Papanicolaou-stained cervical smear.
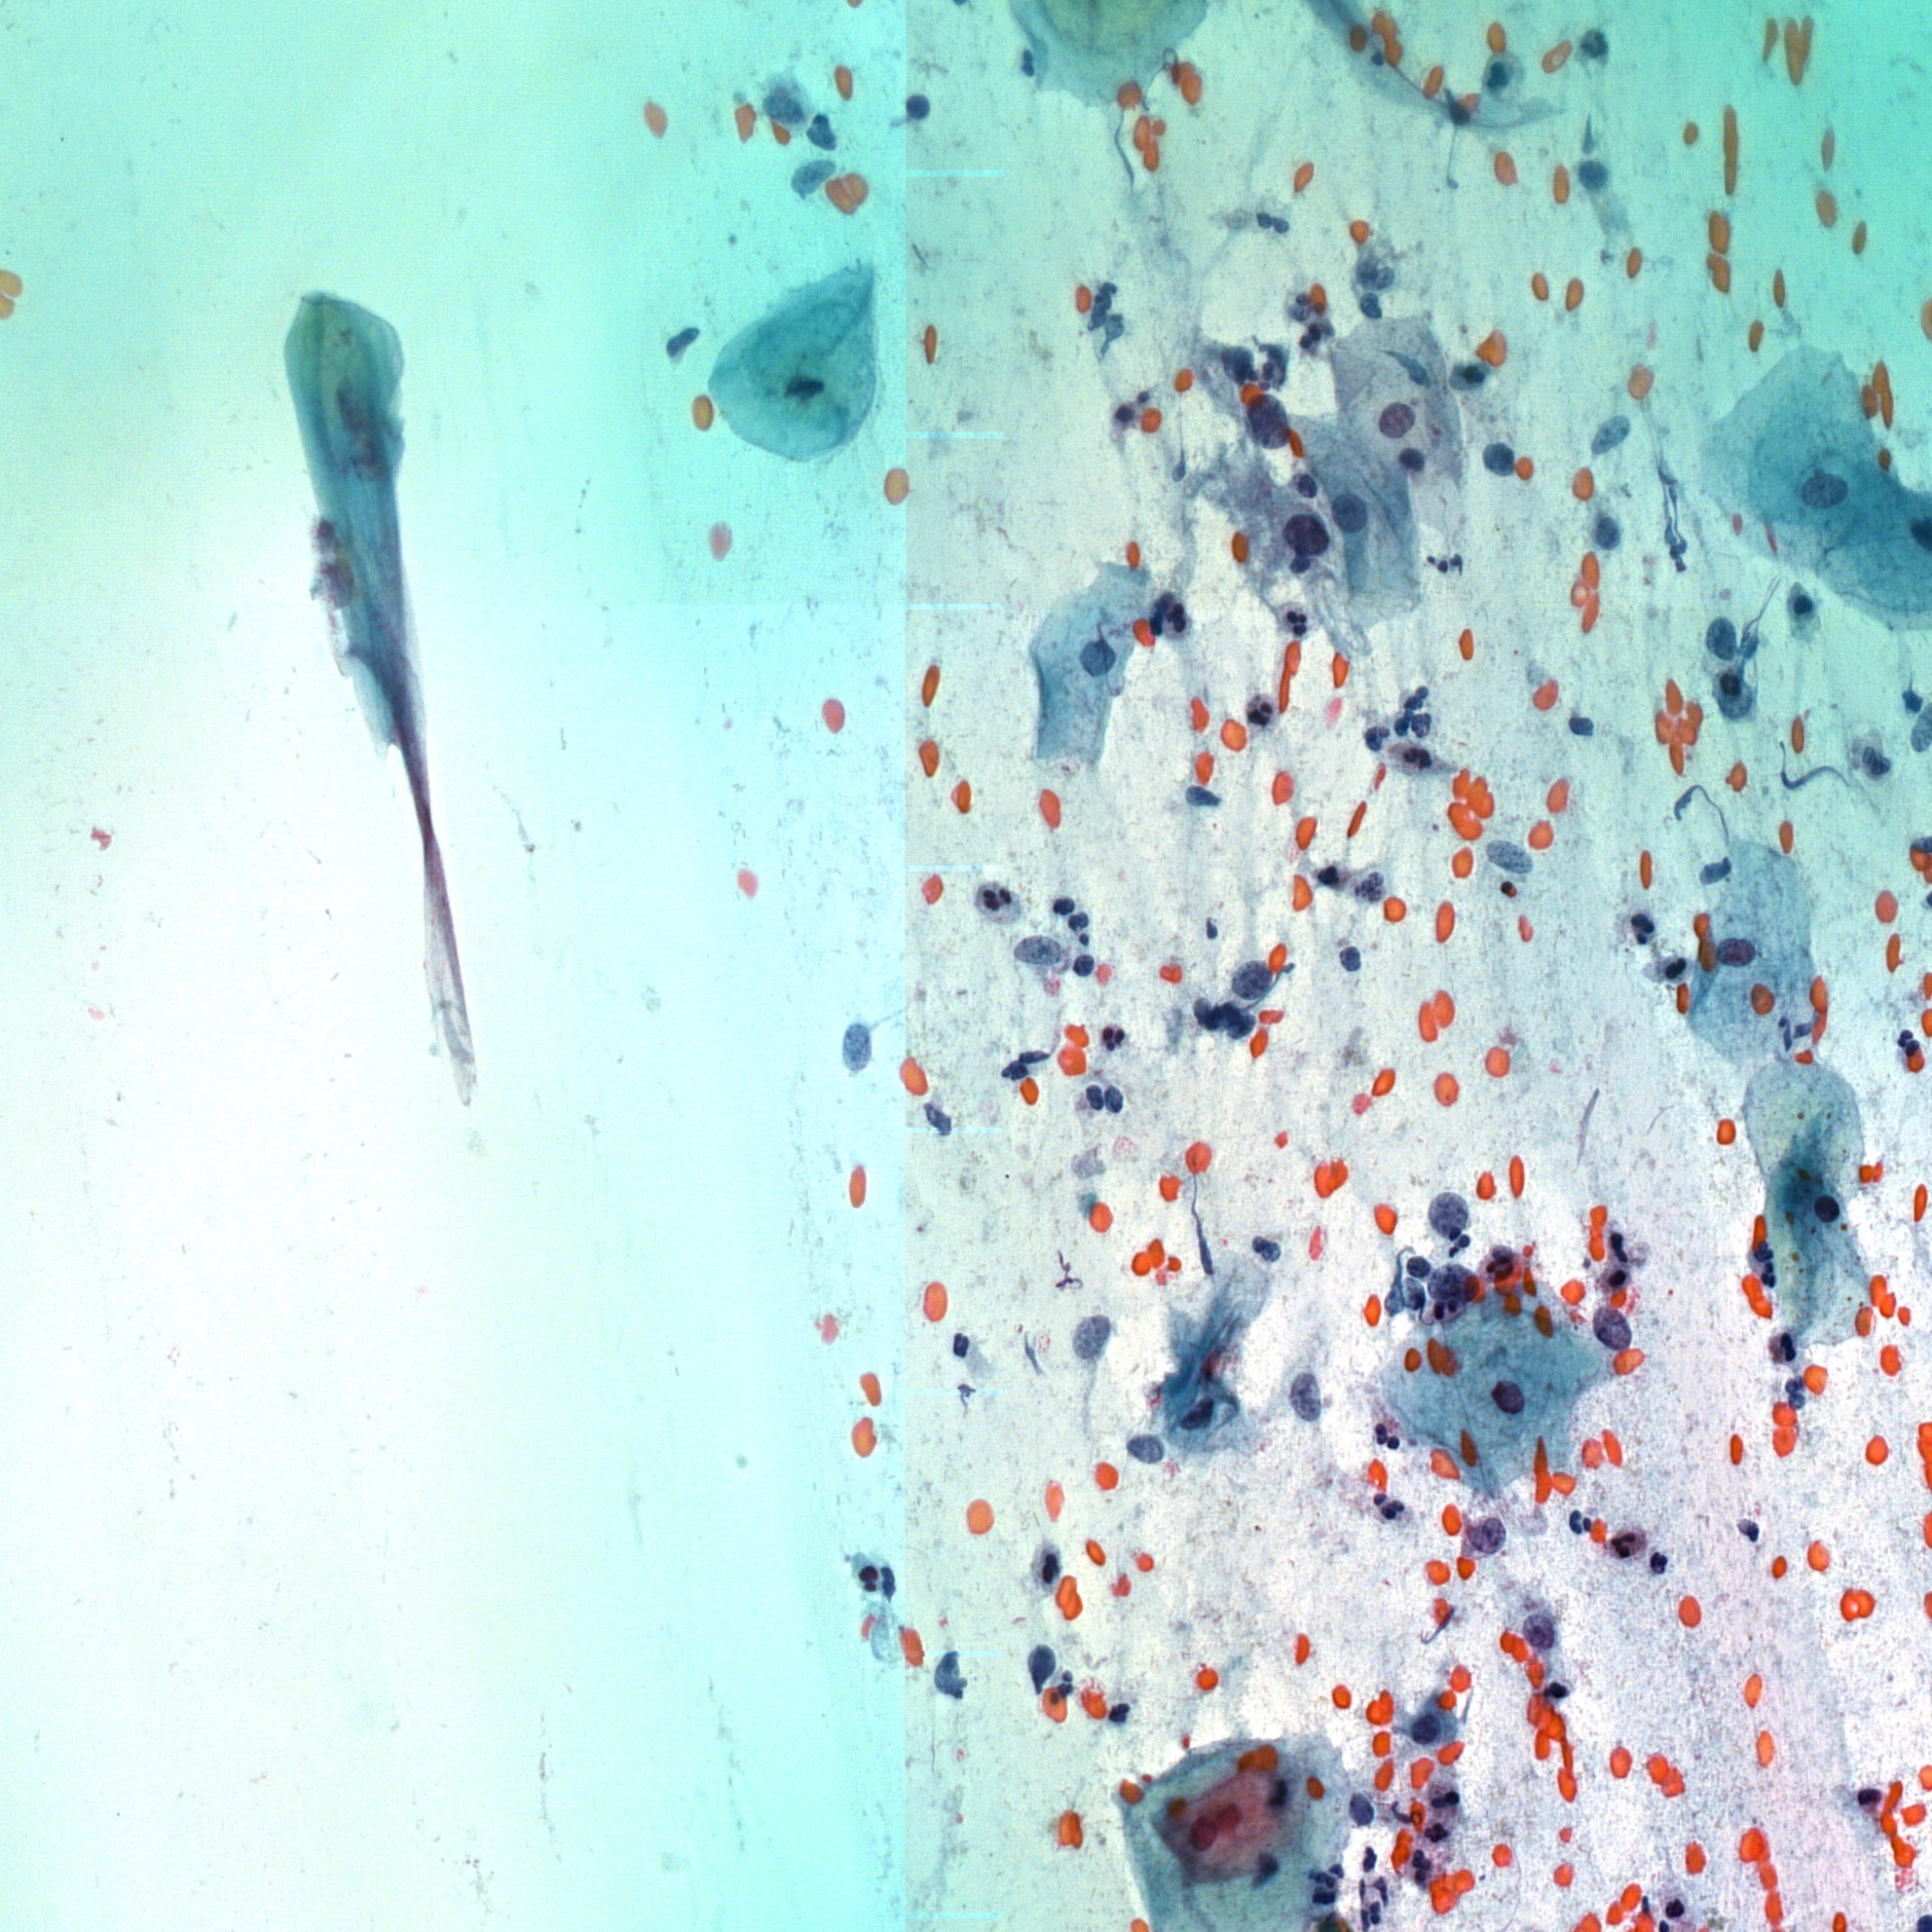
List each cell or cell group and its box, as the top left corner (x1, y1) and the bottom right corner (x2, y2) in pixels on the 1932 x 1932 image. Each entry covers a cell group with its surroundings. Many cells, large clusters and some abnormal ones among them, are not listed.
Abnormal cells (epithelial cell abnormality) at x1=207, y1=213, x2=502, y2=779
Normal cells (NILM) at x1=1041, y1=1641, x2=1448, y2=1931